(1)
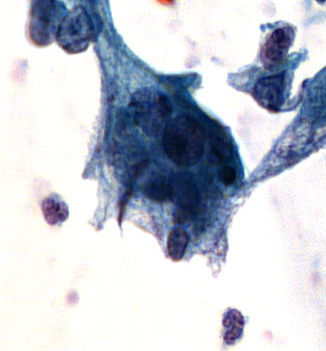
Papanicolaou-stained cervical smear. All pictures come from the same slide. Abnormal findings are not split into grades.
Abnormal cells (epithelial cell abnormality).
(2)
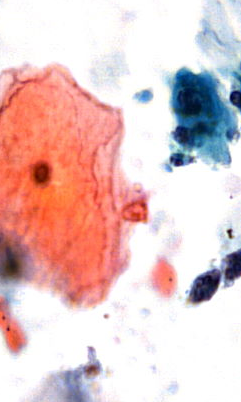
Classified as negative for intraepithelial lesion or malignancy (NILM).
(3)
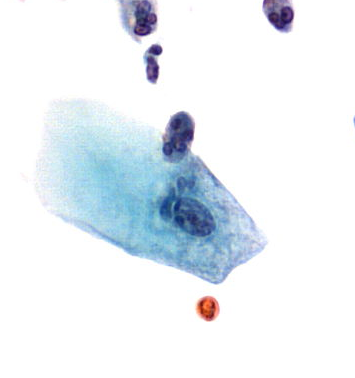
Interpretation: negative for intraepithelial lesion or malignancy (NILM).
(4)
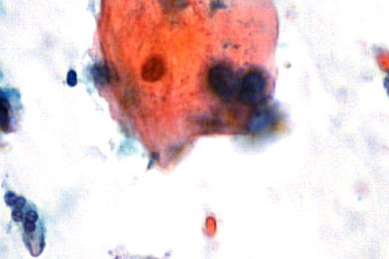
Negative for intraepithelial lesion or malignancy (NILM).
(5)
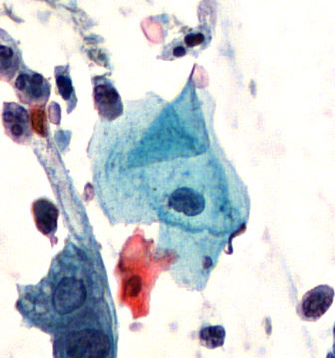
Negative for intraepithelial lesion or malignancy (NILM).